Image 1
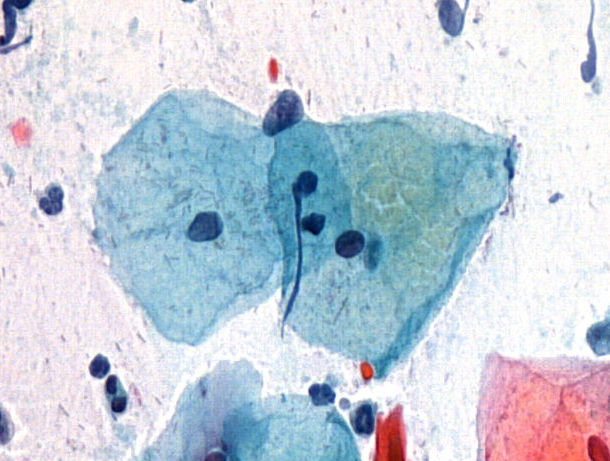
Papanicolaou-stained cervical smear.
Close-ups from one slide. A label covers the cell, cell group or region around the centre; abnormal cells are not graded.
Classified as negative for intraepithelial lesion or malignancy (NILM).
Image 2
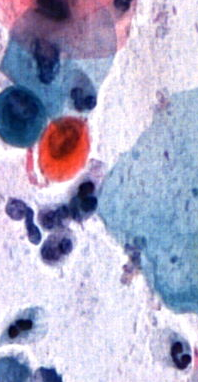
Seen here: not interpretable.
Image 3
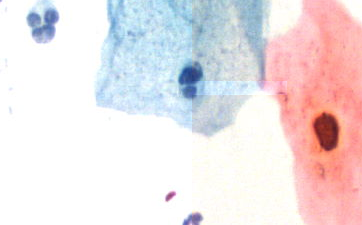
Negative for intraepithelial lesion or malignancy (NILM).
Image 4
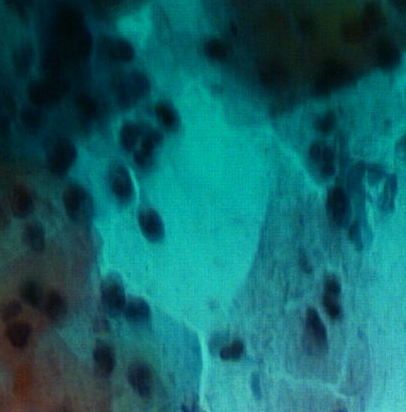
Seen here: not interpretable.
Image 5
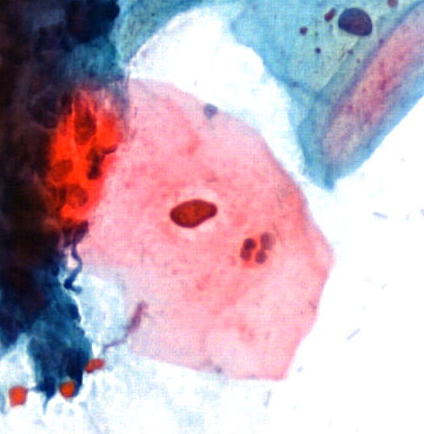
Seen here: negative for intraepithelial lesion or malignancy (NILM).